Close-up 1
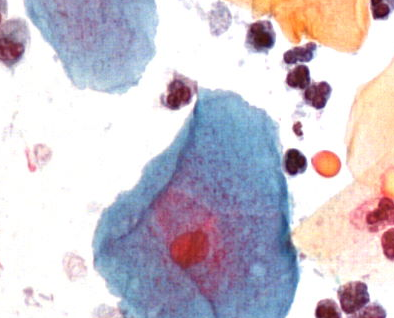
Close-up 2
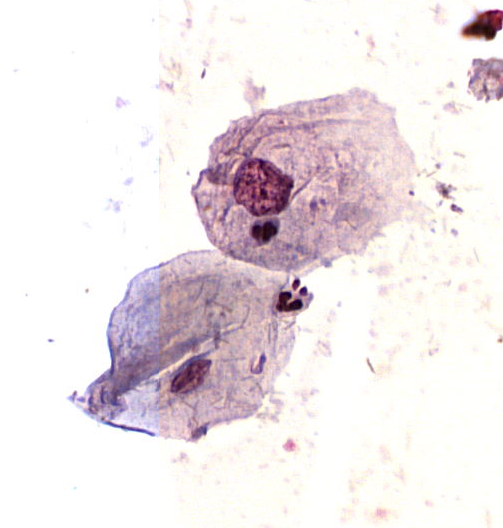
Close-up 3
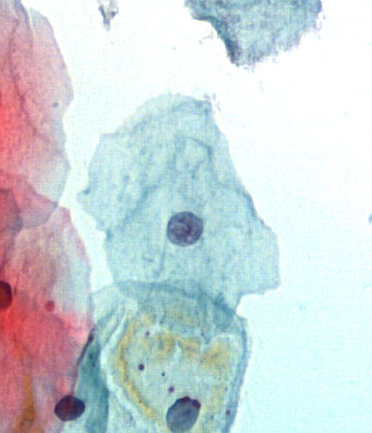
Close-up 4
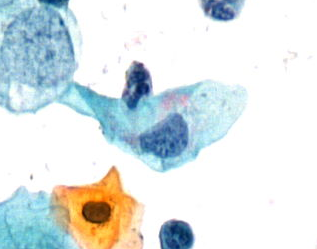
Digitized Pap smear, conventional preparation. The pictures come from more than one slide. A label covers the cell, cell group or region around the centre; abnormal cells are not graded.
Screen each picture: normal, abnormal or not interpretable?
Close-up 1: no epithelial abnormality (NILM)
Close-up 2: abnormal epithelial cells
Close-up 3: no epithelial abnormality (NILM)
Close-up 4: abnormal epithelial cells